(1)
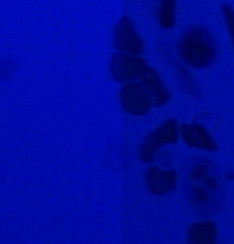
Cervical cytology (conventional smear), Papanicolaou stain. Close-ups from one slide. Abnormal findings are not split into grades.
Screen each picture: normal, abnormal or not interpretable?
Unsuitable for assessment.
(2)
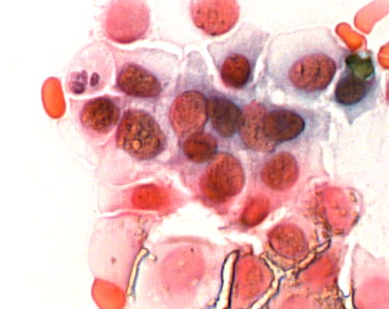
Classified as abnormal epithelial cells.
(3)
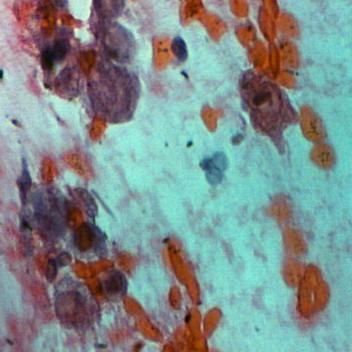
Classified as unsuitable for assessment.
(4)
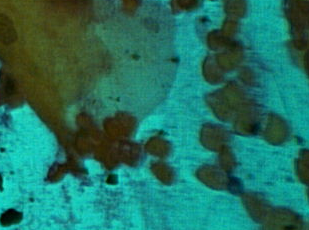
Classified as unsuitable for assessment.